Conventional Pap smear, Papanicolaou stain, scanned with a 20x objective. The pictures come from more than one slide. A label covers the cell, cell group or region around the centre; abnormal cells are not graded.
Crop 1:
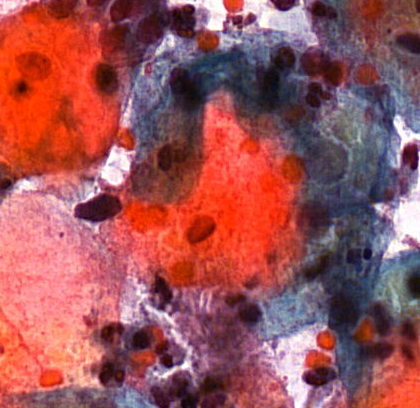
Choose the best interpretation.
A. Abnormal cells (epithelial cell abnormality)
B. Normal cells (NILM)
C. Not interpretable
B. Normal cells (NILM)
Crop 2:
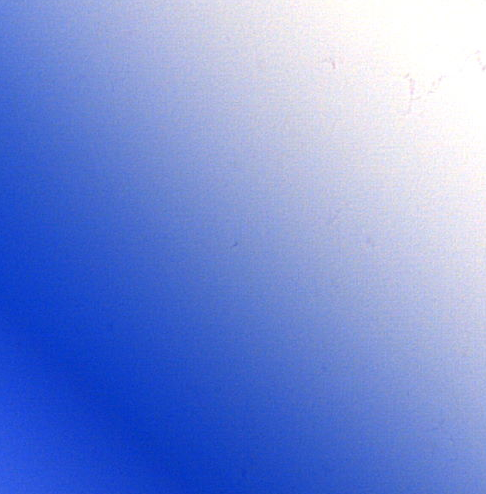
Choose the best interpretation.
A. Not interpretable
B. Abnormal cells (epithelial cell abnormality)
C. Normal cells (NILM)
A. Not interpretable
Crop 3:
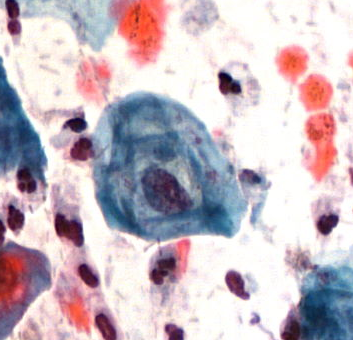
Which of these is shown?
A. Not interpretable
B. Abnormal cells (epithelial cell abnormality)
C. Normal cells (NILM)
B. Abnormal cells (epithelial cell abnormality)